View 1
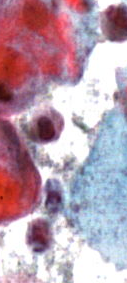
Cervical cytology (conventional smear), Papanicolaou stain.
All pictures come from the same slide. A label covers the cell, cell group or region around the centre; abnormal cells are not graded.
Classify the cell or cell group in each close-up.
Not suitable for evaluation.
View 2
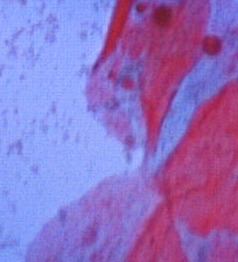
Read as normal, NILM.
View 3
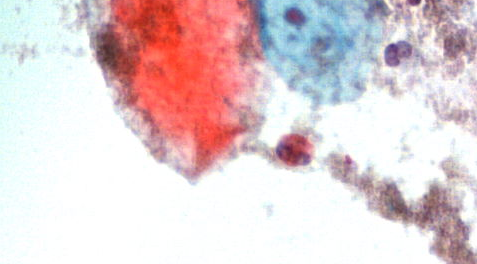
Read as not suitable for evaluation.
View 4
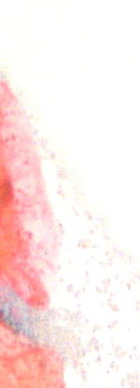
Read as not suitable for evaluation.
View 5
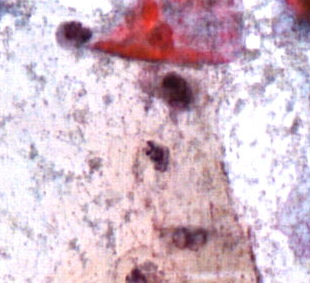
Not suitable for evaluation.
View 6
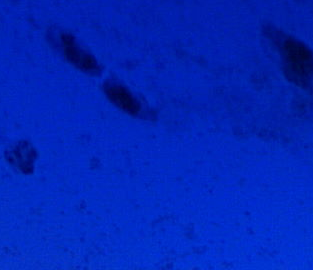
Classified as not suitable for evaluation.